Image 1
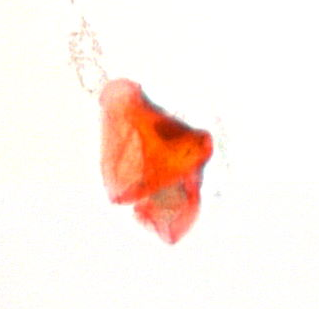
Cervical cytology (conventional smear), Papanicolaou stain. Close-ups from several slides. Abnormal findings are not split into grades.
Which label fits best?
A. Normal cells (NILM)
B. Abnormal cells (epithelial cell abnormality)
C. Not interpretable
A. Normal cells (NILM)
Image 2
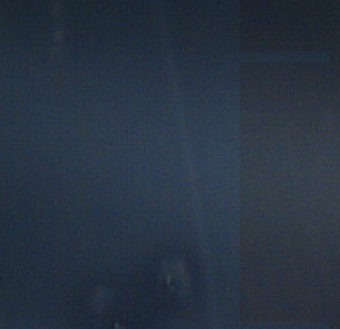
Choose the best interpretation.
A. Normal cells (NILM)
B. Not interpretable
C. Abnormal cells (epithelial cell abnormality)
B. Not interpretable
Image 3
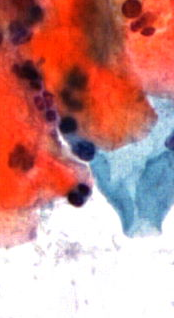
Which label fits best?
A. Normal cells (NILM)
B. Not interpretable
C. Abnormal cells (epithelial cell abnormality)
B. Not interpretable